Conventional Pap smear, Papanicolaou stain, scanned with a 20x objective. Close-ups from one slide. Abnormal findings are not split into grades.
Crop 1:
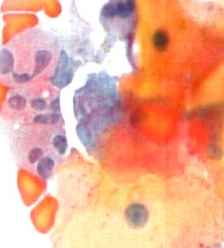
Screening result: normal cells (NILM)
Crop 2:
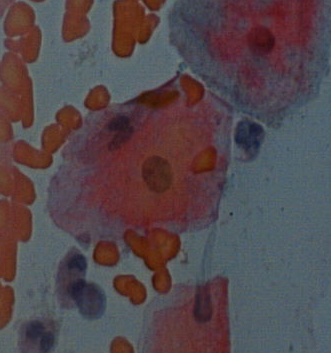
Screening result: normal cells (NILM)
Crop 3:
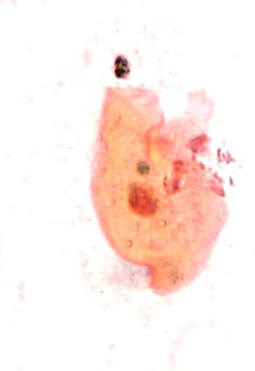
Screening result: normal cells (NILM)
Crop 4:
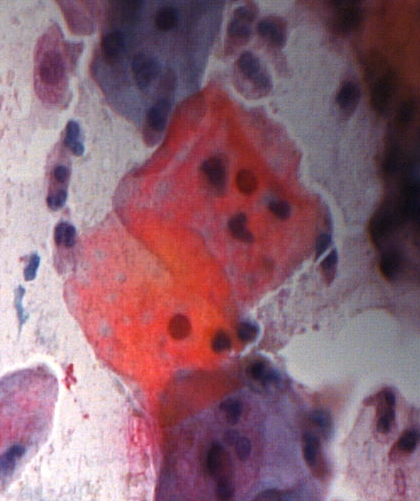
Screening result: normal cells (NILM)
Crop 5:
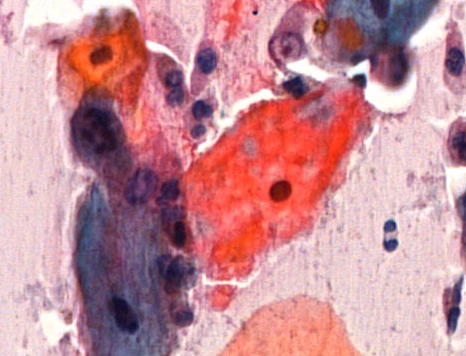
Screening result: normal cells (NILM)